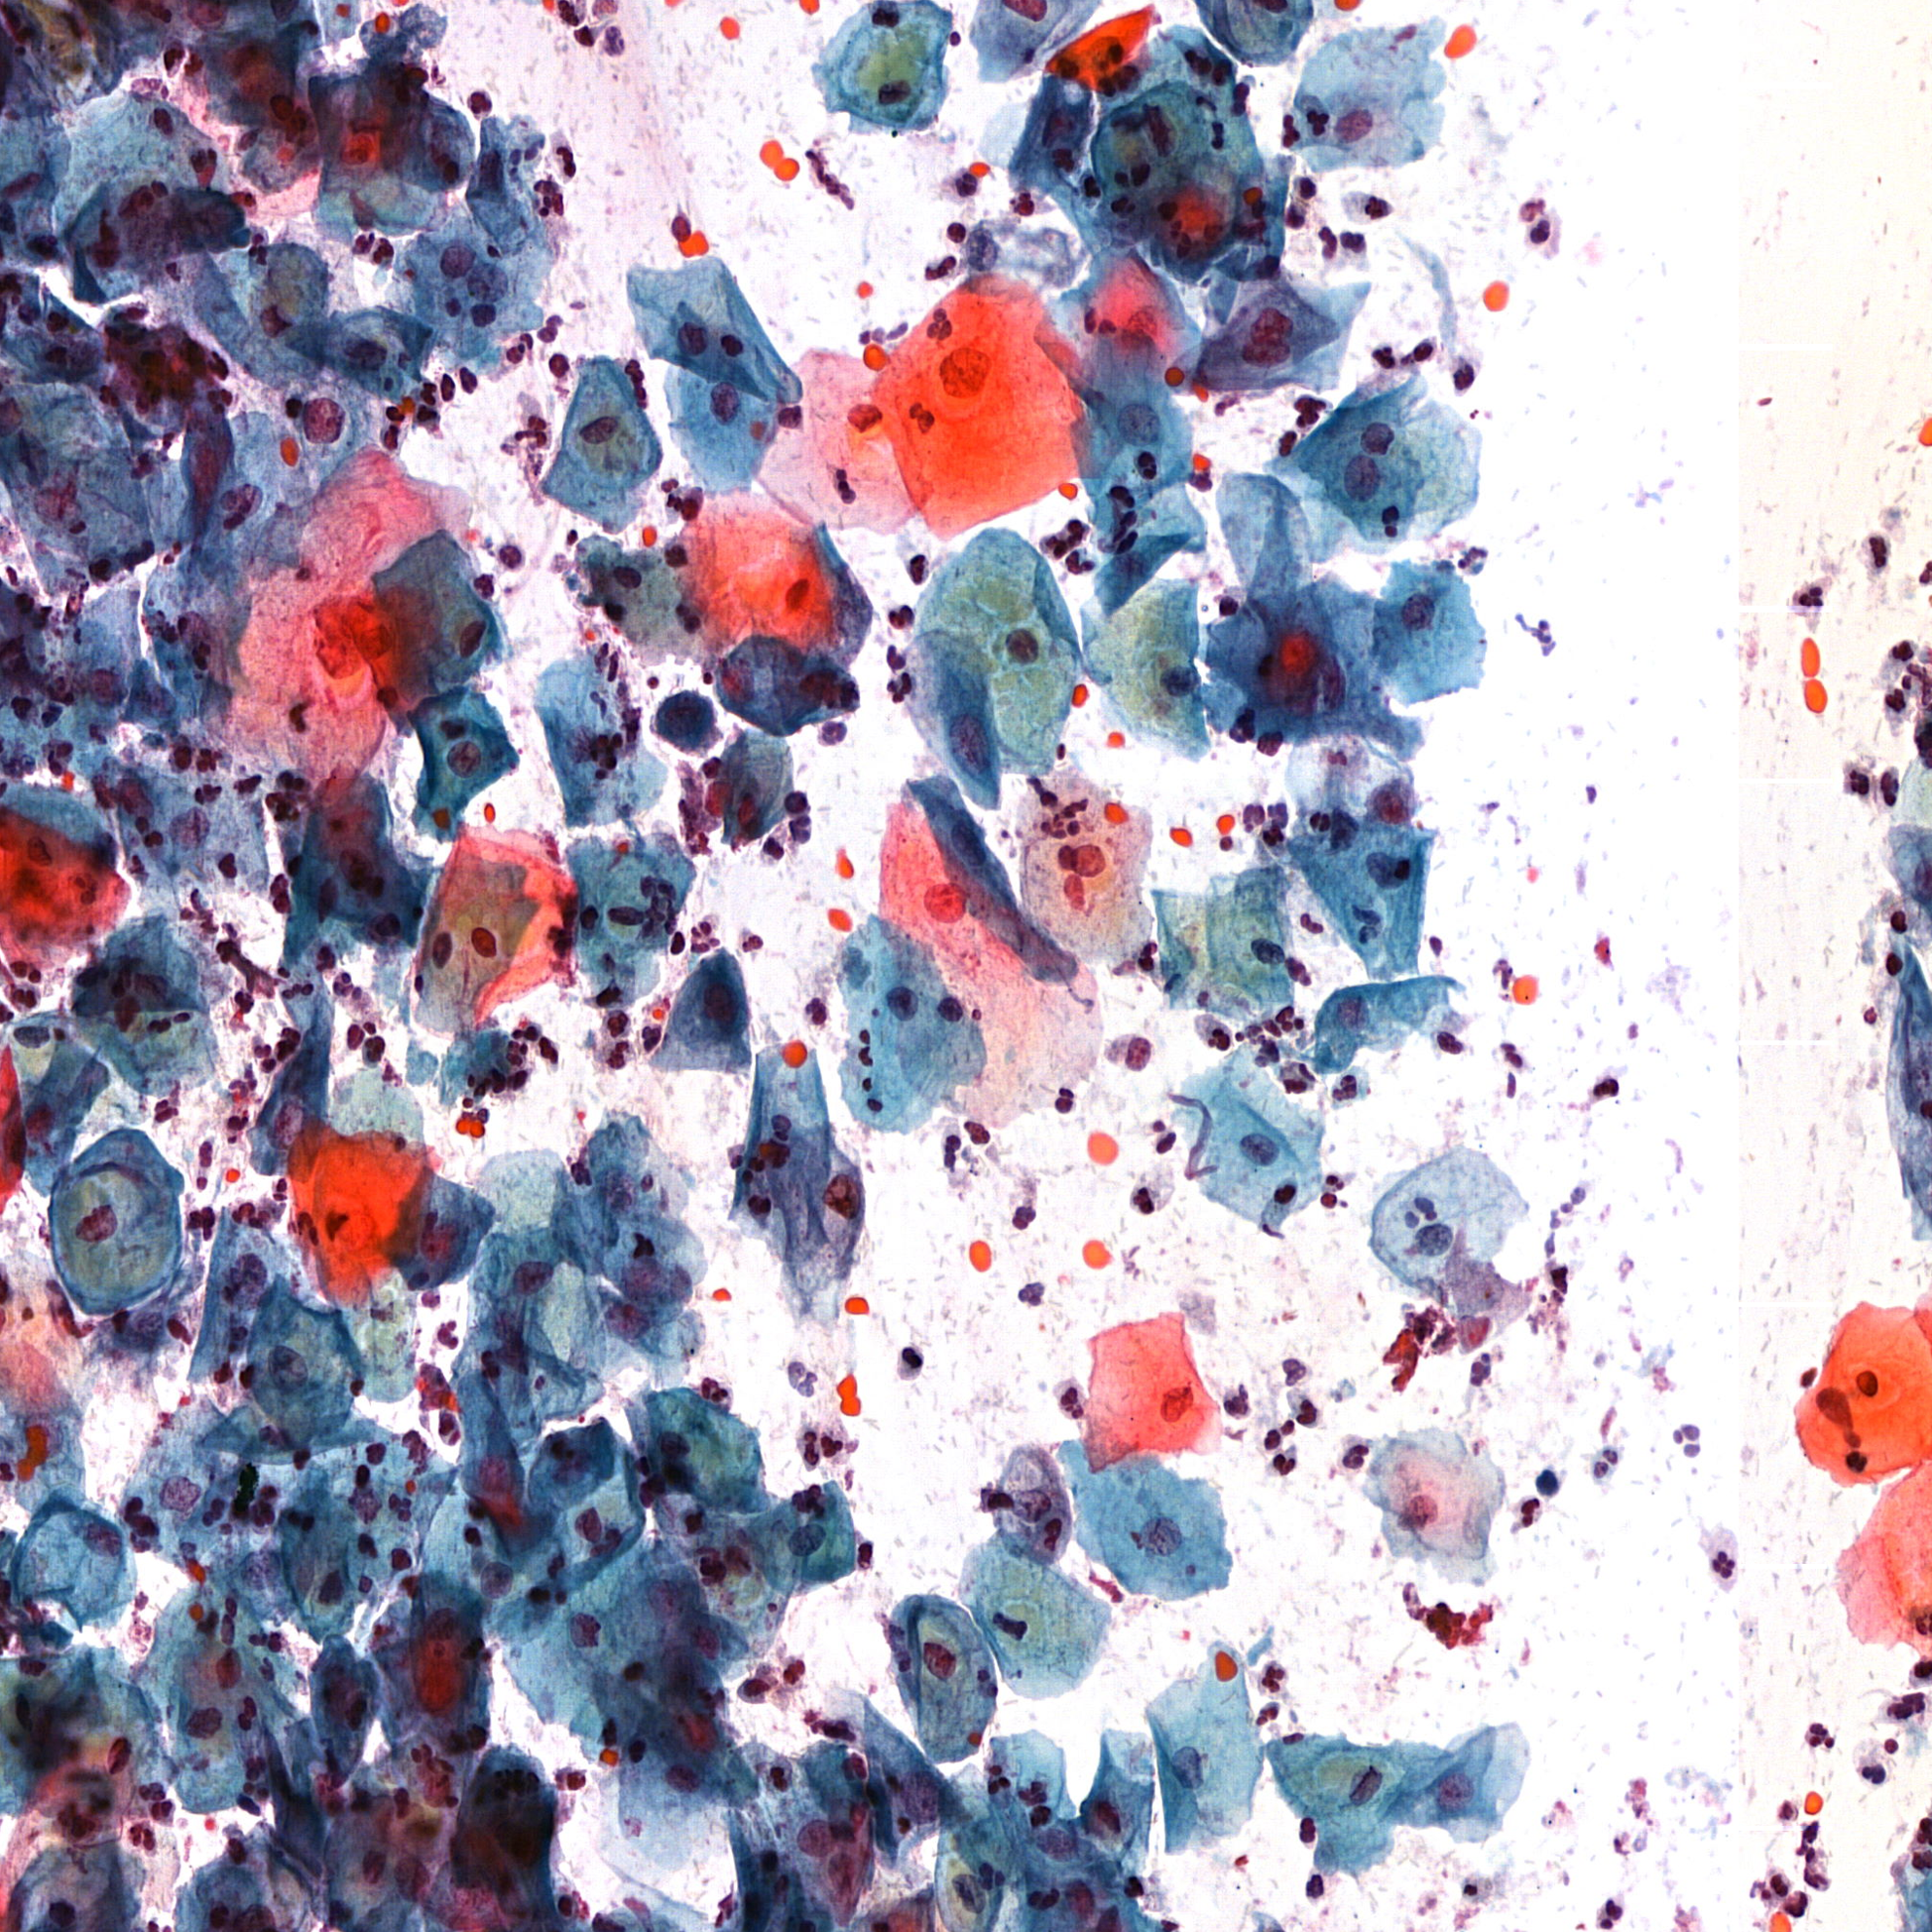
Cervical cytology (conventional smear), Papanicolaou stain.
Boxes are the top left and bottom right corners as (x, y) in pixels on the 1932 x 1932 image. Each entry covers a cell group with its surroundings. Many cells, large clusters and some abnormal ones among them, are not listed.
Abnormal cells (epithelial cell abnormality): (295, 18), (556, 313); (320, 98), (648, 455); (1129, 194), (1447, 472); (976, 180), (1287, 660); (334, 484), (588, 740); (0, 1038), (276, 1412); (325, 1033), (785, 1524)
No epithelial abnormality (NILM): (724, 0), (1036, 222); (1200, 0), (1535, 261); (980, 0), (1365, 331); (0, 845), (307, 1180); (1091, 972), (1415, 1314); (651, 983), (952, 1379); (1277, 1058), (1613, 1405); (1282, 1341), (1591, 1664)